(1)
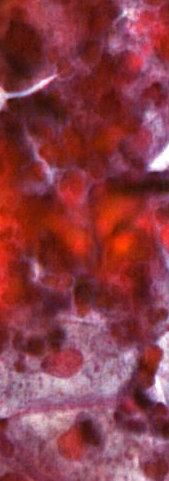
Conventional Pap smear, Papanicolaou stain, scanned with a 20x objective.
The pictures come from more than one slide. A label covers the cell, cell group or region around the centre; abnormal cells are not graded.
Seen here: unsuitable for assessment.
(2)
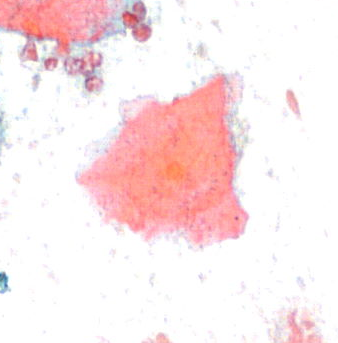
Unsuitable for assessment.
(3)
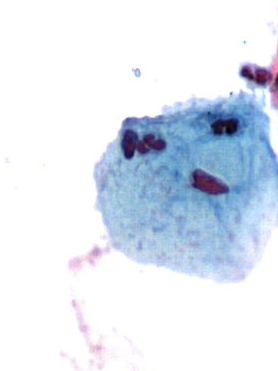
Classified as normal cells (NILM).
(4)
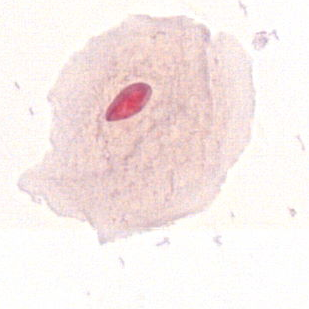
Normal cells (NILM).
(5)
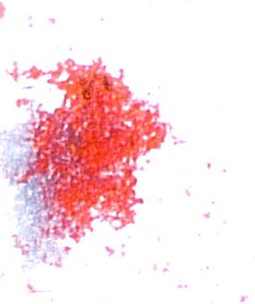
Seen here: unsuitable for assessment.